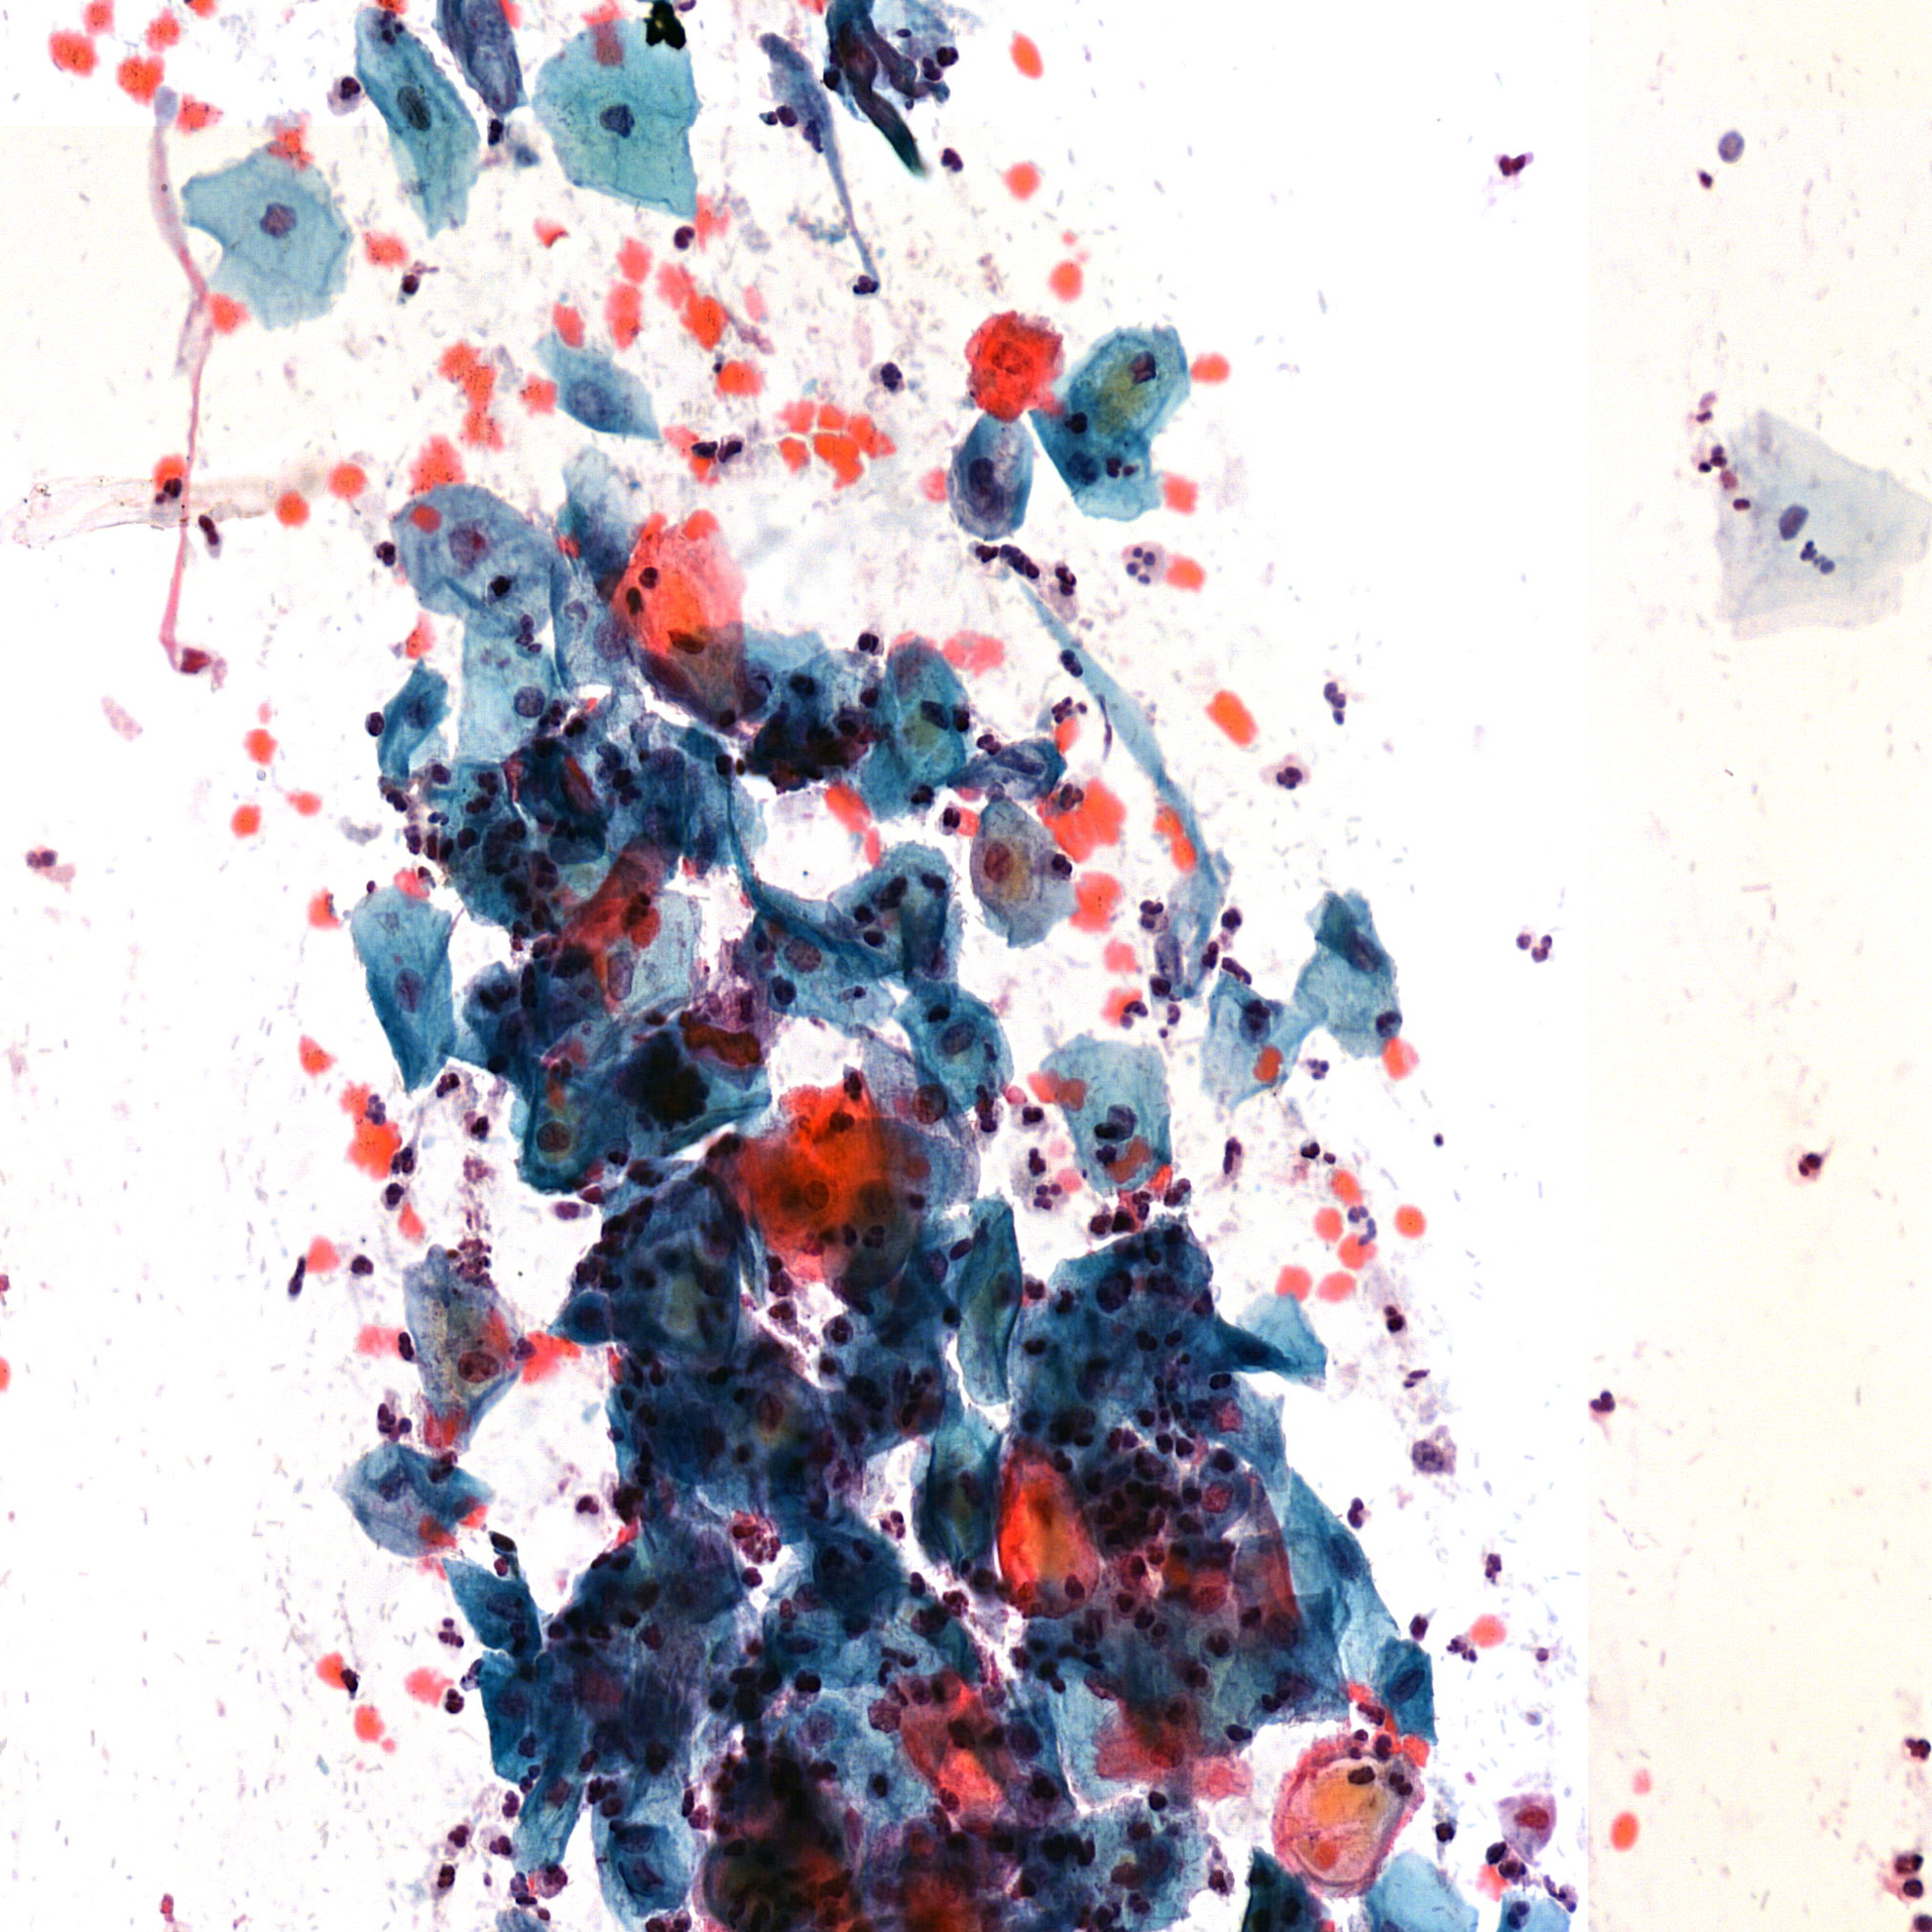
Papanicolaou-stained cervical smear.
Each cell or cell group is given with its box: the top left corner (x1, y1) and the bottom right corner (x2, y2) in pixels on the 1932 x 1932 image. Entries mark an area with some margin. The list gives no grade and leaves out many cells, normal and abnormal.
1. Normal cells (NILM): x1=92, y1=55, x2=439, y2=413
2. Normal cells (NILM): x1=886, y1=718, x2=1165, y2=1031
3. Normal cells (NILM): x1=1203, y1=806, x2=1492, y2=1144
4. Normal cells (NILM): x1=319, y1=1164, x2=612, y2=1518
5. Abnormal cells (epithelial cell abnormality): x1=257, y1=1355, x2=574, y2=1645